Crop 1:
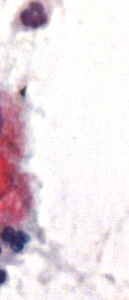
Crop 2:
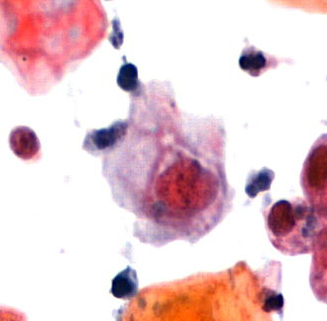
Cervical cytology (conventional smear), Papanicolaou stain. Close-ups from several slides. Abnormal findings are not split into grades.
Crop 1: not suitable for evaluation
Crop 2: abnormal cells (epithelial cell abnormality)